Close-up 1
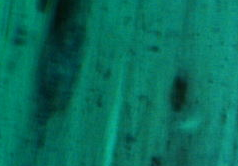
Conventional Pap smear, Papanicolaou stain, scanned with a 20x objective.
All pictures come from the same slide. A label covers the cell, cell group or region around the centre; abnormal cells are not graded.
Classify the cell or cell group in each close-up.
Classified as not interpretable.
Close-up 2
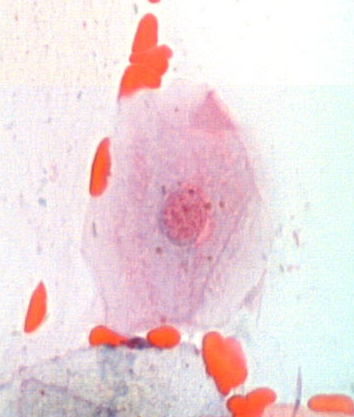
Interpretation: no epithelial abnormality (NILM).
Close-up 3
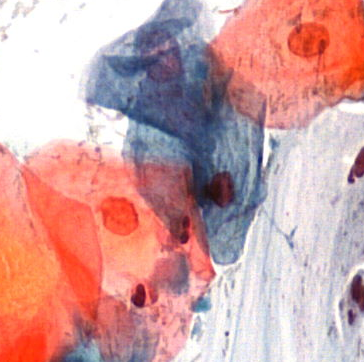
Classified as no epithelial abnormality (NILM).
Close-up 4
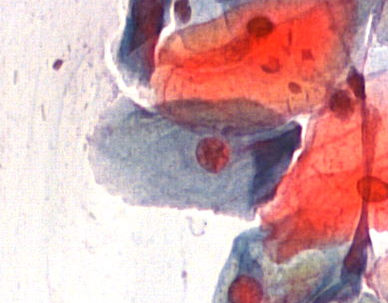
Interpretation: no epithelial abnormality (NILM).
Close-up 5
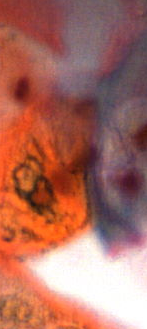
Seen here: not interpretable.
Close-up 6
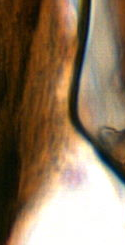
Read as not interpretable.